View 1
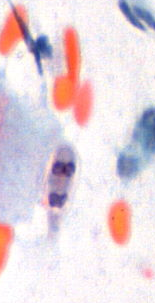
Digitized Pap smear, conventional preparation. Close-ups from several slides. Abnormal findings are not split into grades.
Read as not interpretable.
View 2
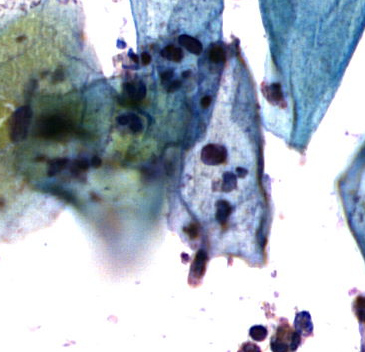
Negative for intraepithelial lesion or malignancy (NILM).